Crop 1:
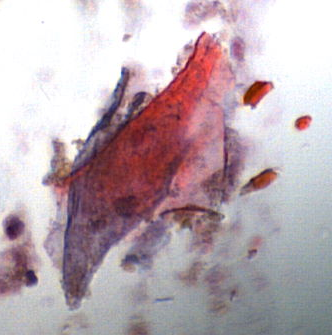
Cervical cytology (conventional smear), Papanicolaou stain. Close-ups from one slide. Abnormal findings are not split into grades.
Screening result: not interpretable
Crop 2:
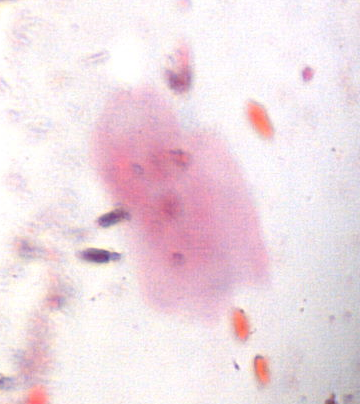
Screening result: not interpretable
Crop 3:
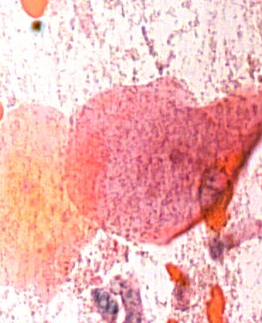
Screening result: not interpretable
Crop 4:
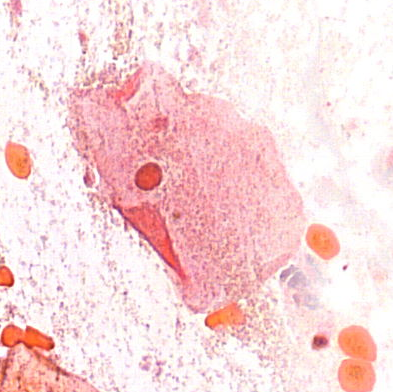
Screening result: not interpretable
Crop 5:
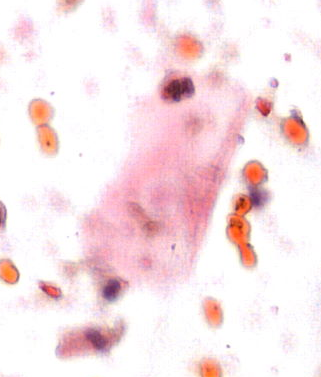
Screening result: not interpretable